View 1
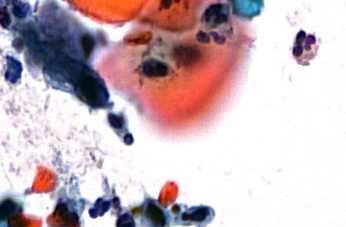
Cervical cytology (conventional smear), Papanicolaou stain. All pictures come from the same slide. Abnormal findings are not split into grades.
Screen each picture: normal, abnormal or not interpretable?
Seen here: unsuitable for assessment.
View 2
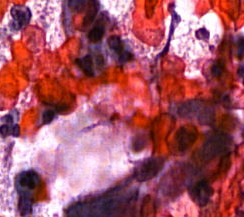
Read as unsuitable for assessment.
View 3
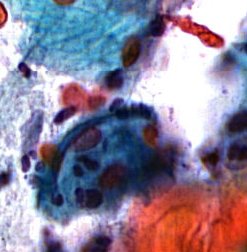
Seen here: unsuitable for assessment.
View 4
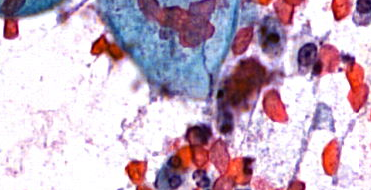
Unsuitable for assessment.
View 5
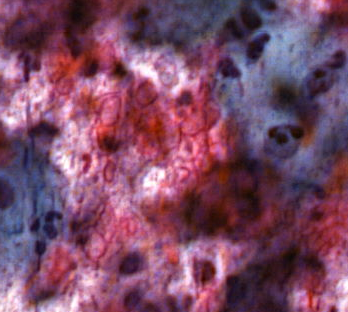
Read as unsuitable for assessment.
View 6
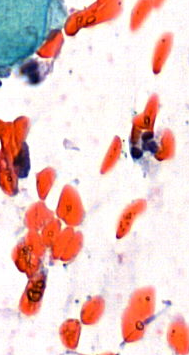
Seen here: unsuitable for assessment.